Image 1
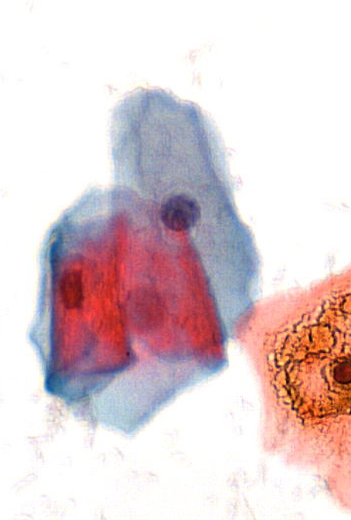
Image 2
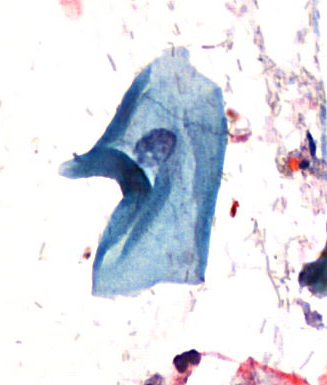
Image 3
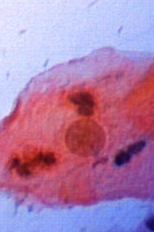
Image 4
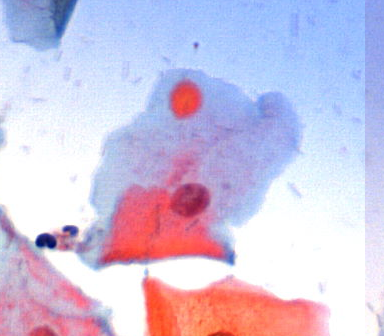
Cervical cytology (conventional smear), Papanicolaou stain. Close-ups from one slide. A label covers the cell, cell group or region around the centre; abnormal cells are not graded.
Image 1: not interpretable
Image 2: normal cells (NILM)
Image 3: normal cells (NILM)
Image 4: normal cells (NILM)